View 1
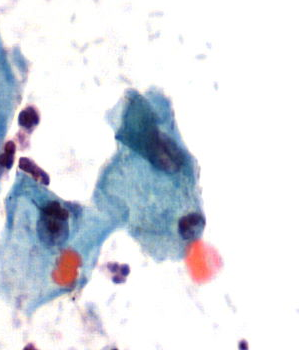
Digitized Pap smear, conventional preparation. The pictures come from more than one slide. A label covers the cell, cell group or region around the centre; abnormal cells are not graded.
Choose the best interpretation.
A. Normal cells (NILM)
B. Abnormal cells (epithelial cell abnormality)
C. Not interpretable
A. Normal cells (NILM)
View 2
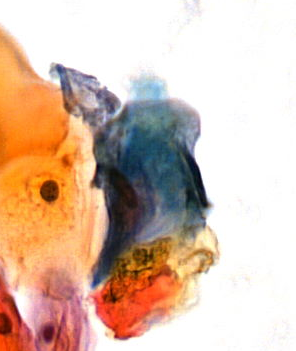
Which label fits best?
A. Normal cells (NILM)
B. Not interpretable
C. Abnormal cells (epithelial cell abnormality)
A. Normal cells (NILM)